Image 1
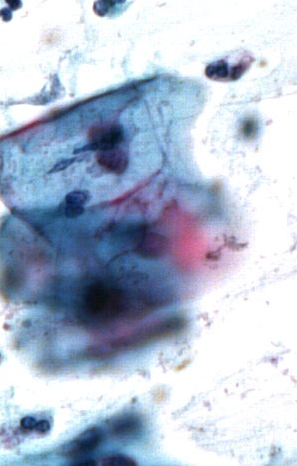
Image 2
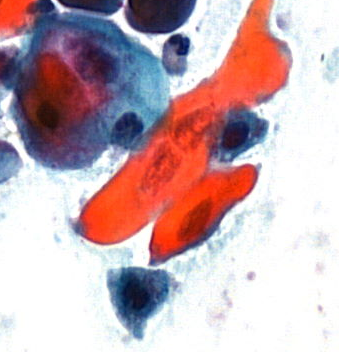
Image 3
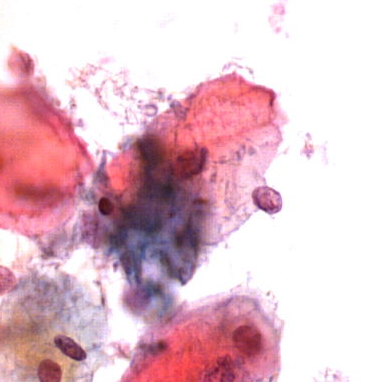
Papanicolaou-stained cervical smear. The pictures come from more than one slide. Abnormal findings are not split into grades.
{"image_1": "normal cells (NILM)", "image_2": "abnormal cells (epithelial cell abnormality)", "image_3": "normal cells (NILM)"}